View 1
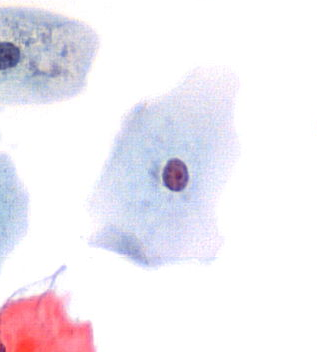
Digitized Pap smear, conventional preparation.
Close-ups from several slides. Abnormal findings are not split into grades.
Interpretation: no epithelial abnormality (NILM).
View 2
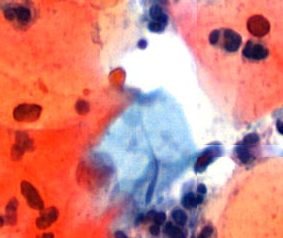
Classified as no epithelial abnormality (NILM).
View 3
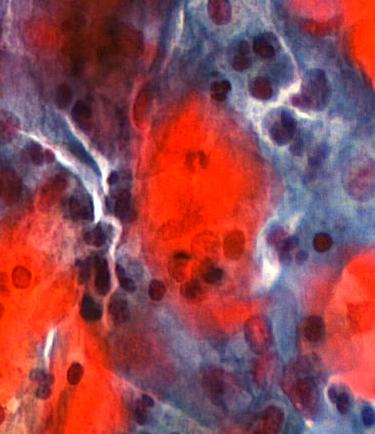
Classified as no epithelial abnormality (NILM).
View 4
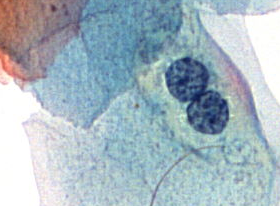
Interpretation: abnormal cells (epithelial cell abnormality).
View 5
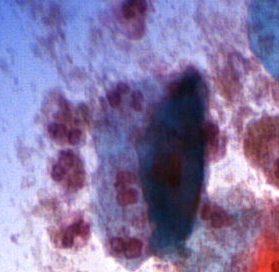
Classified as unsuitable for assessment.
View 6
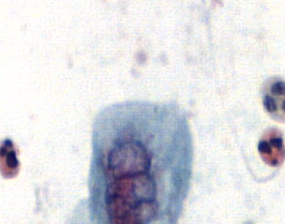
Read as unsuitable for assessment.
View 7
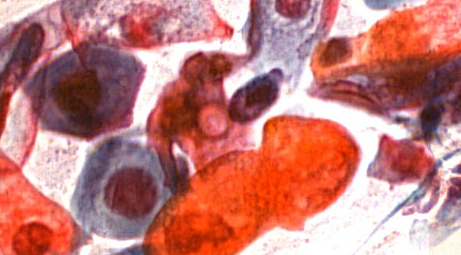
Abnormal cells (epithelial cell abnormality).
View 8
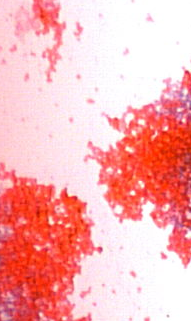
Seen here: unsuitable for assessment.